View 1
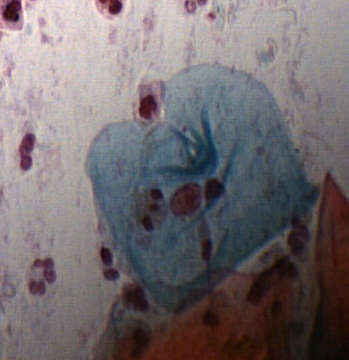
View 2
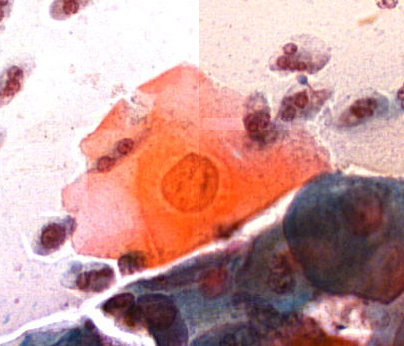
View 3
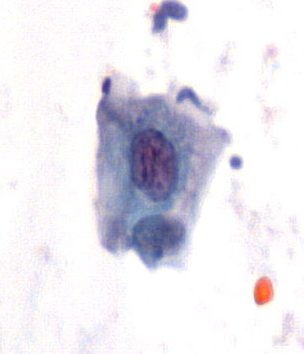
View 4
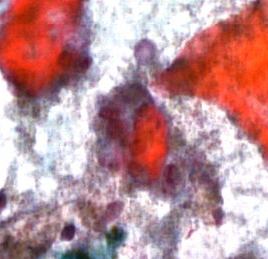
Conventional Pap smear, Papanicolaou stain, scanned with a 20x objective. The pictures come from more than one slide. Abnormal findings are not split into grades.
View 1: normal, NILM
View 2: abnormal epithelial cells
View 3: abnormal epithelial cells
View 4: unsuitable for assessment